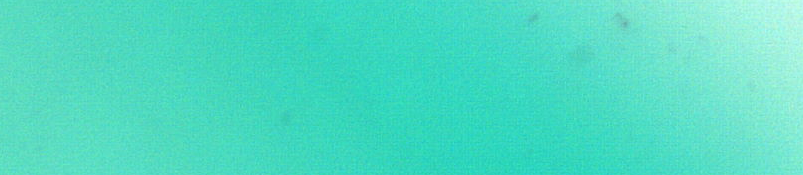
Conventional Pap smear, Papanicolaou stain, scanned with a 20x objective.
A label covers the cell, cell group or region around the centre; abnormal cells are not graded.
Screening result: unsuitable for assessment